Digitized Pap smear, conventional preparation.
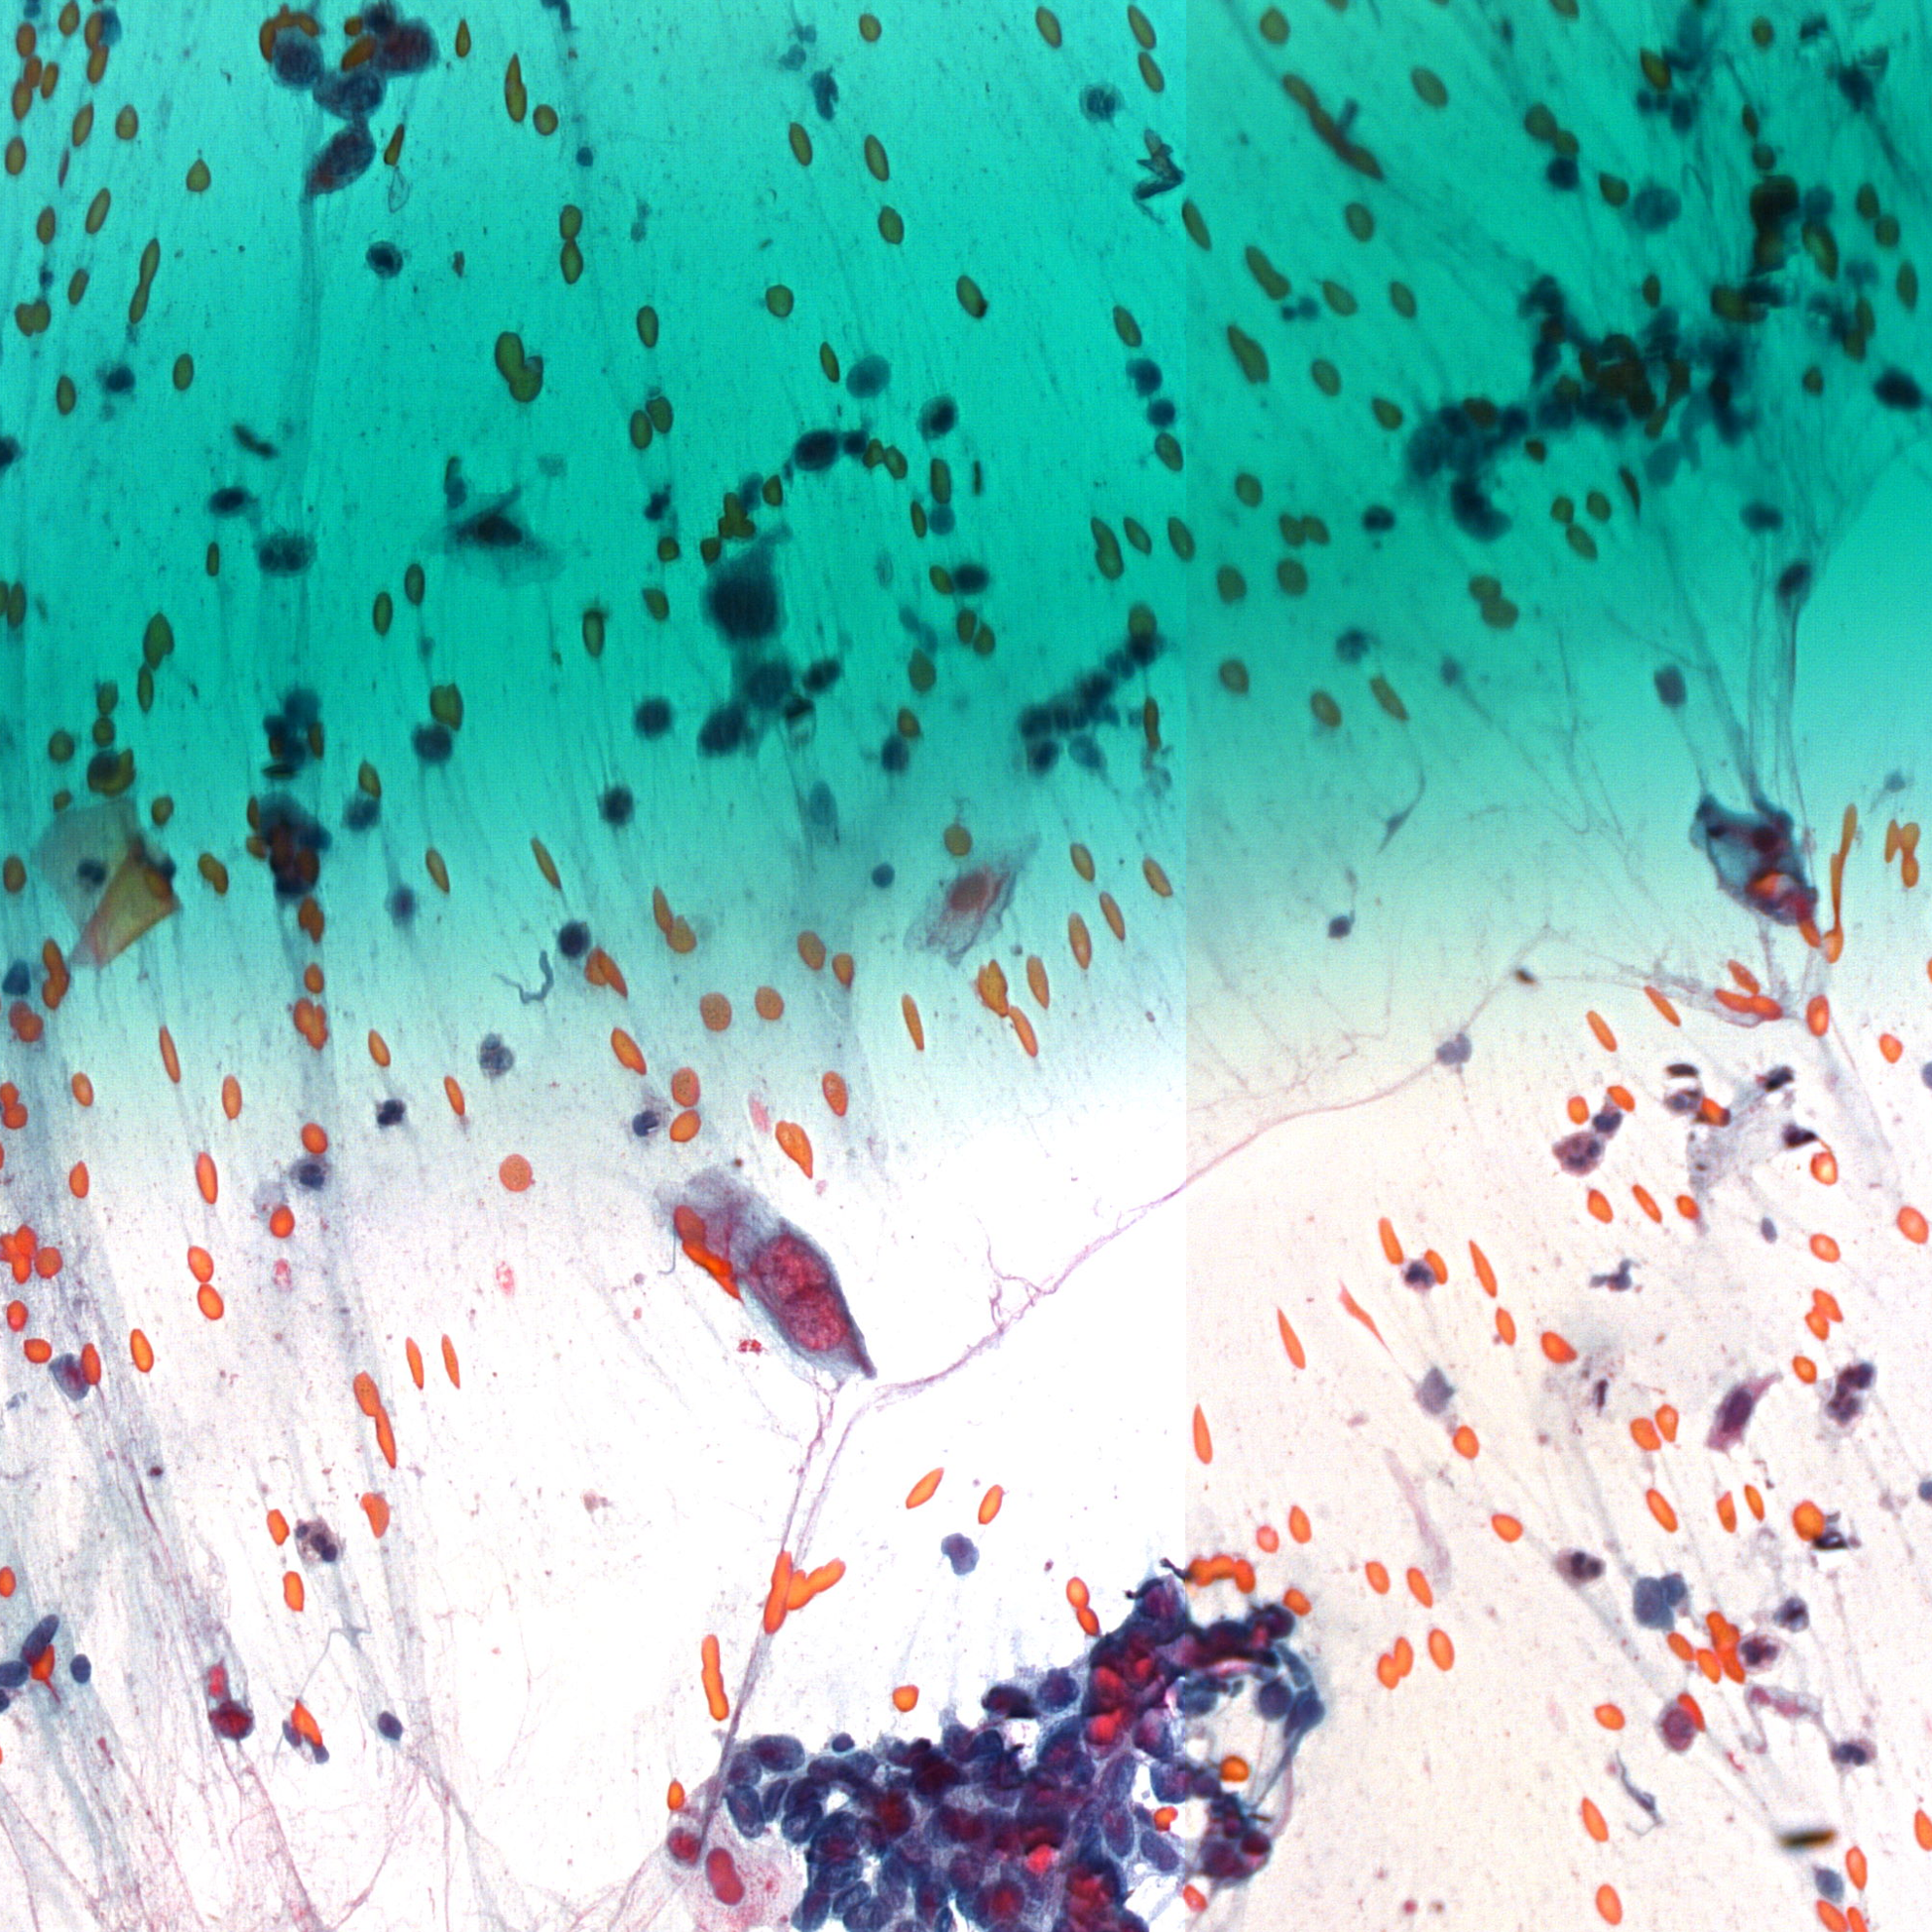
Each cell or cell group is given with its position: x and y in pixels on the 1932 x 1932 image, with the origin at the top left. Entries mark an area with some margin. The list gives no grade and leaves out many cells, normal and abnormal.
Not interpretable at x=26, y=49
Normal cells (NILM) at x=199, y=967
Abnormal epithelial cells at x=790, y=1301
Abnormal epithelial cells at x=1245, y=1675
Abnormal epithelial cells at x=734, y=1894